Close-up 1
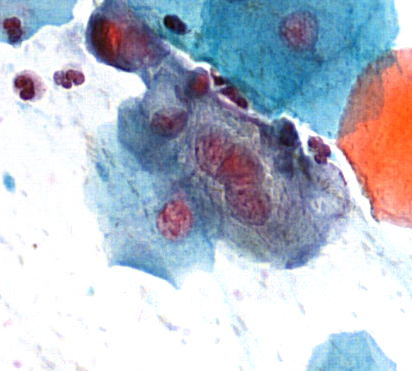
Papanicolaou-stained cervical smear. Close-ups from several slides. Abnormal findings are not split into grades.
Screening result: epithelial cell abnormality
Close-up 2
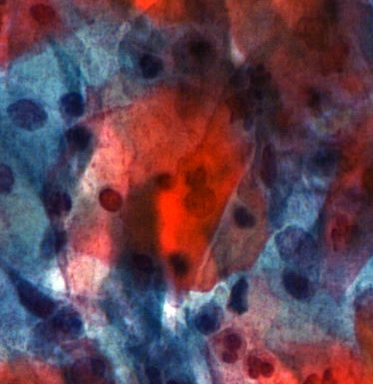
Screening result: normal, NILM
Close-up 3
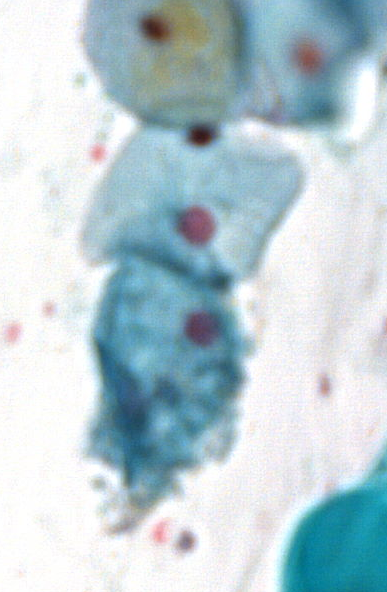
Screening result: not interpretable
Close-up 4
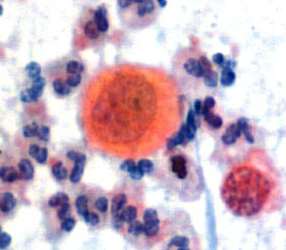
Screening result: epithelial cell abnormality
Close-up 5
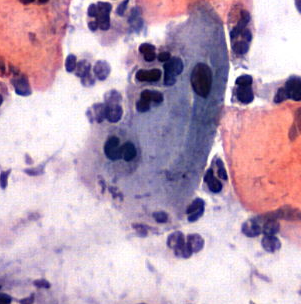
Screening result: normal, NILM
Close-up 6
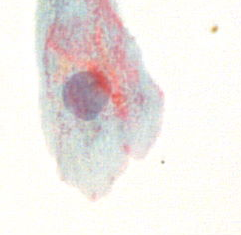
Screening result: epithelial cell abnormality